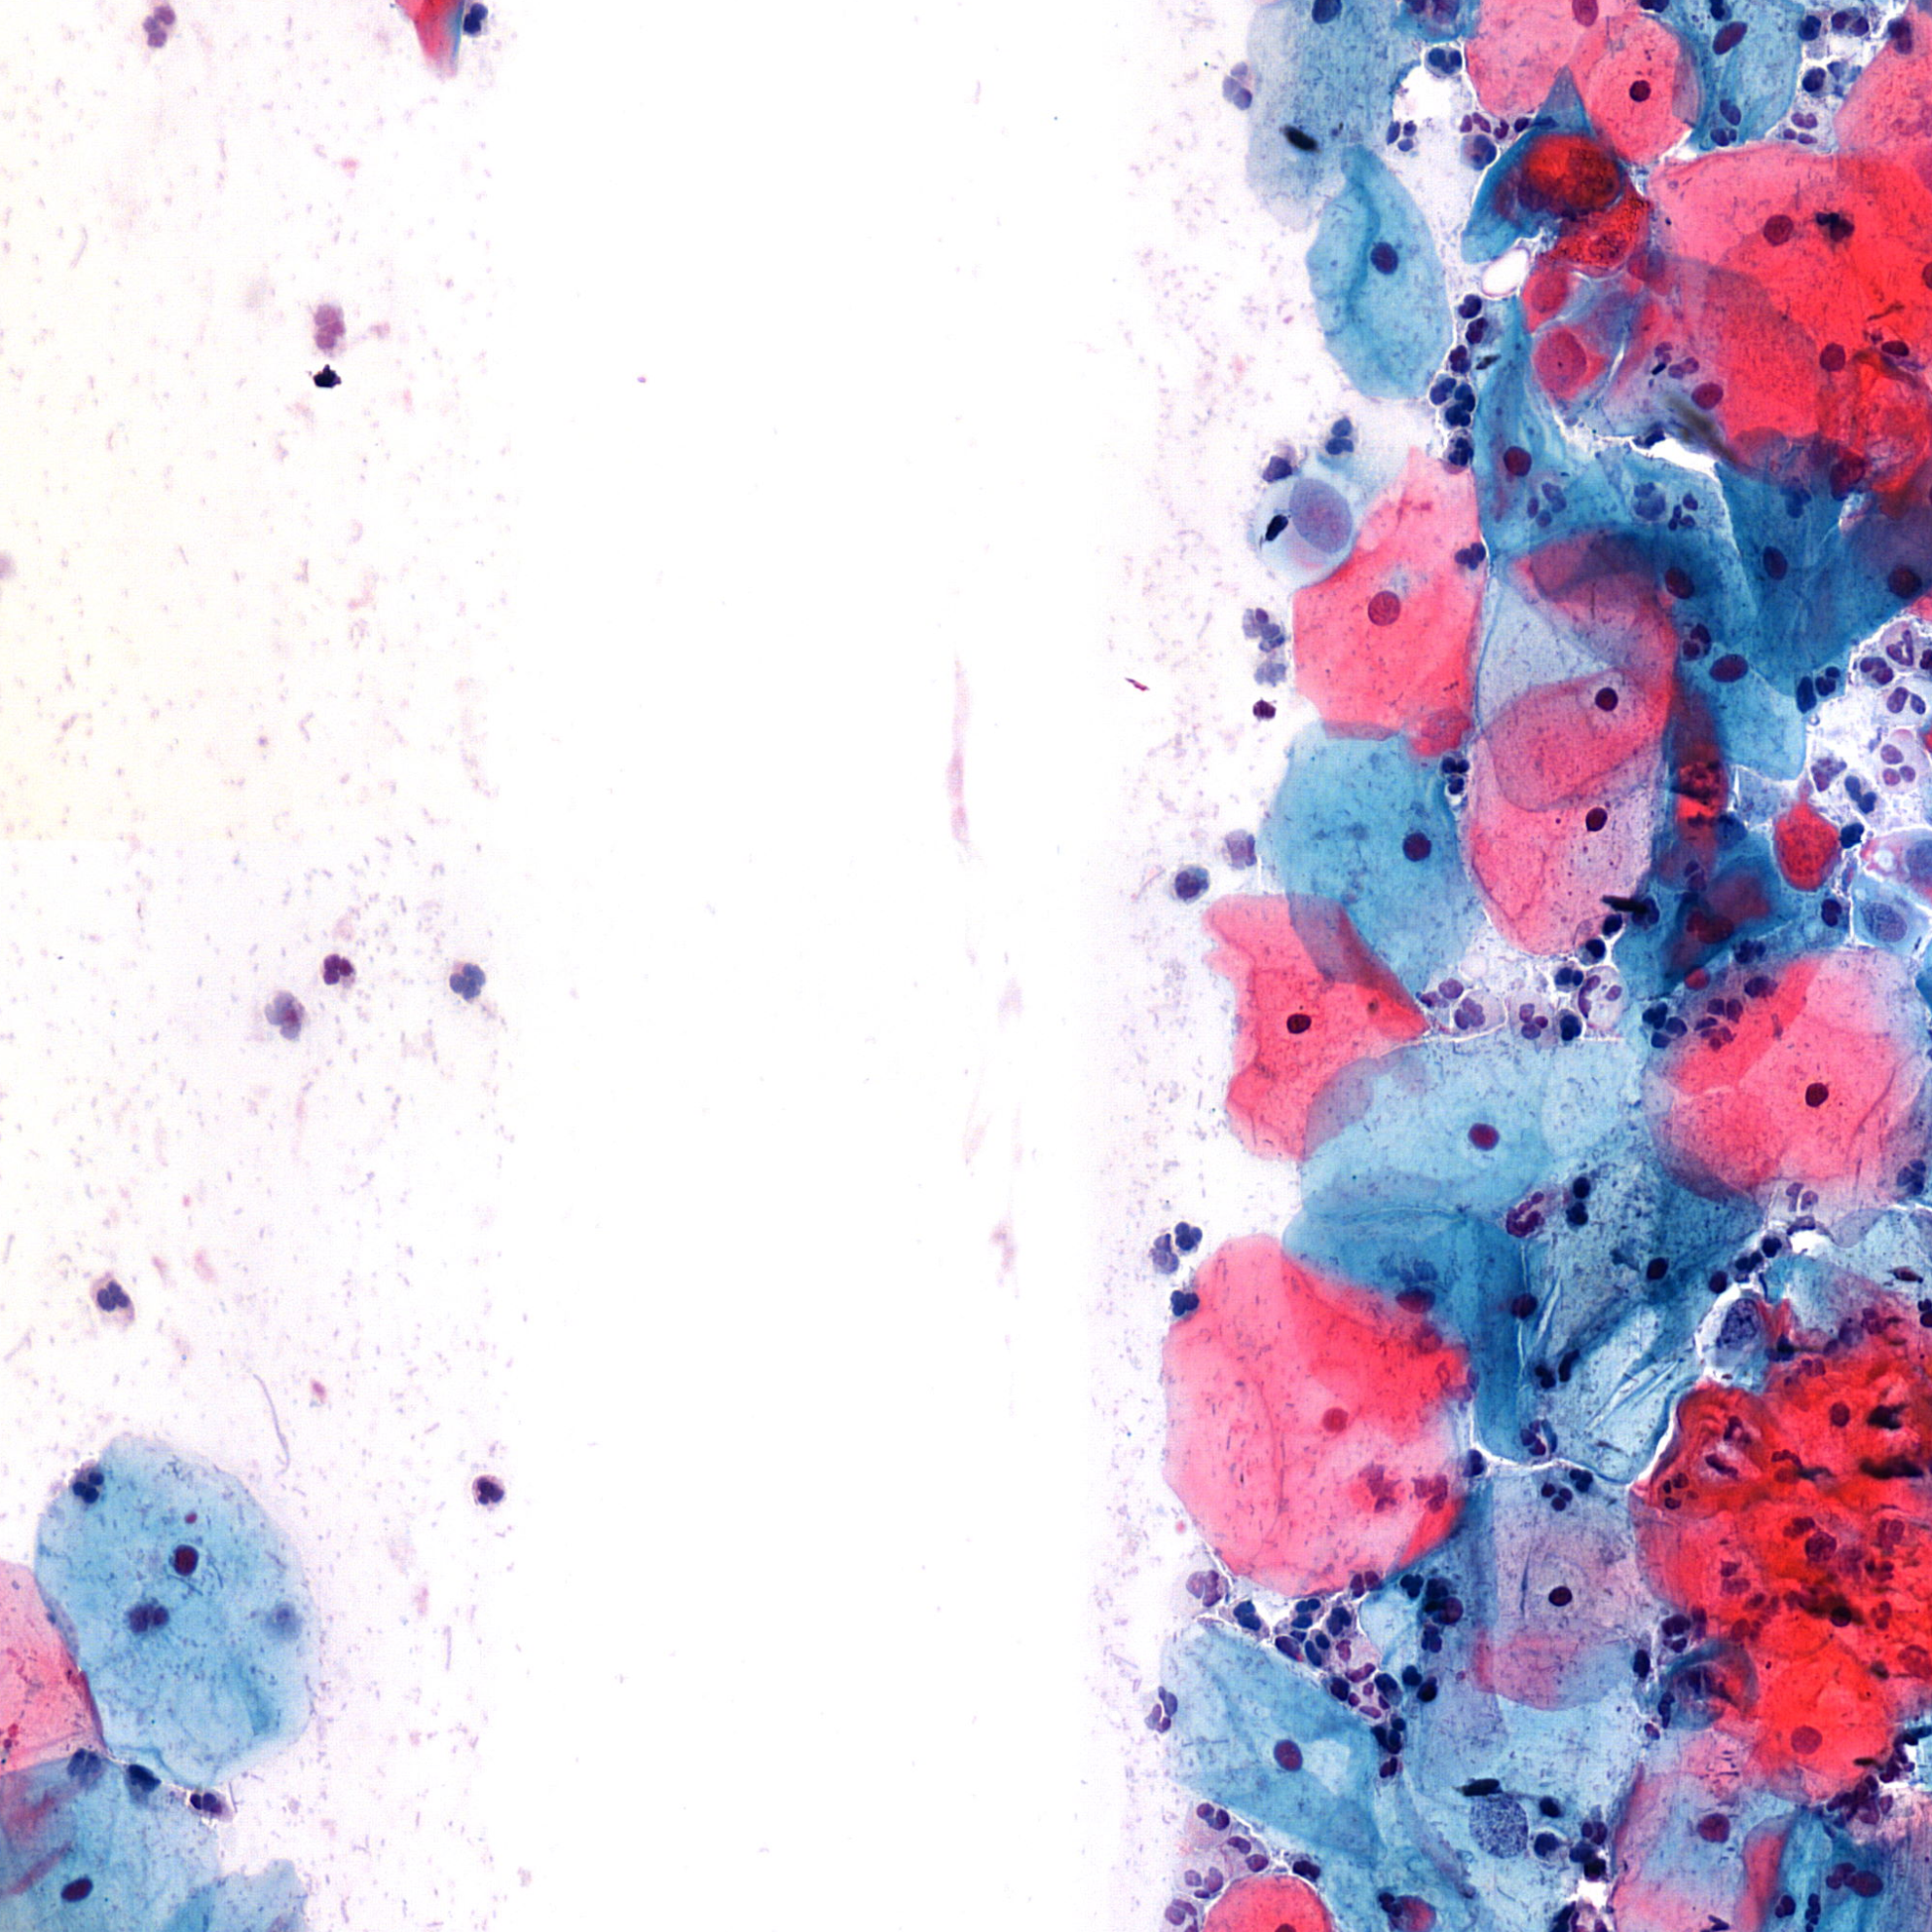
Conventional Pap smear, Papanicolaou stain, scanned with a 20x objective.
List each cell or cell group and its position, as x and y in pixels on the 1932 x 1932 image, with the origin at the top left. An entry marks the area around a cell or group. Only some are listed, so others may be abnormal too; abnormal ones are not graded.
No epithelial abnormality (NILM): x=1612, y=781; x=1369, y=845; x=194, y=1601